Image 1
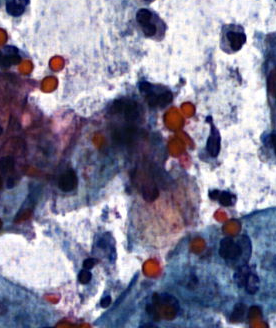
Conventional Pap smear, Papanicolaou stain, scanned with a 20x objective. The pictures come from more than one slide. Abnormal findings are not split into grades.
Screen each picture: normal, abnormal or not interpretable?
Classified as not suitable for evaluation.
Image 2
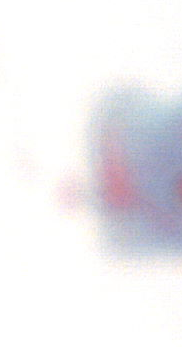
Read as not suitable for evaluation.